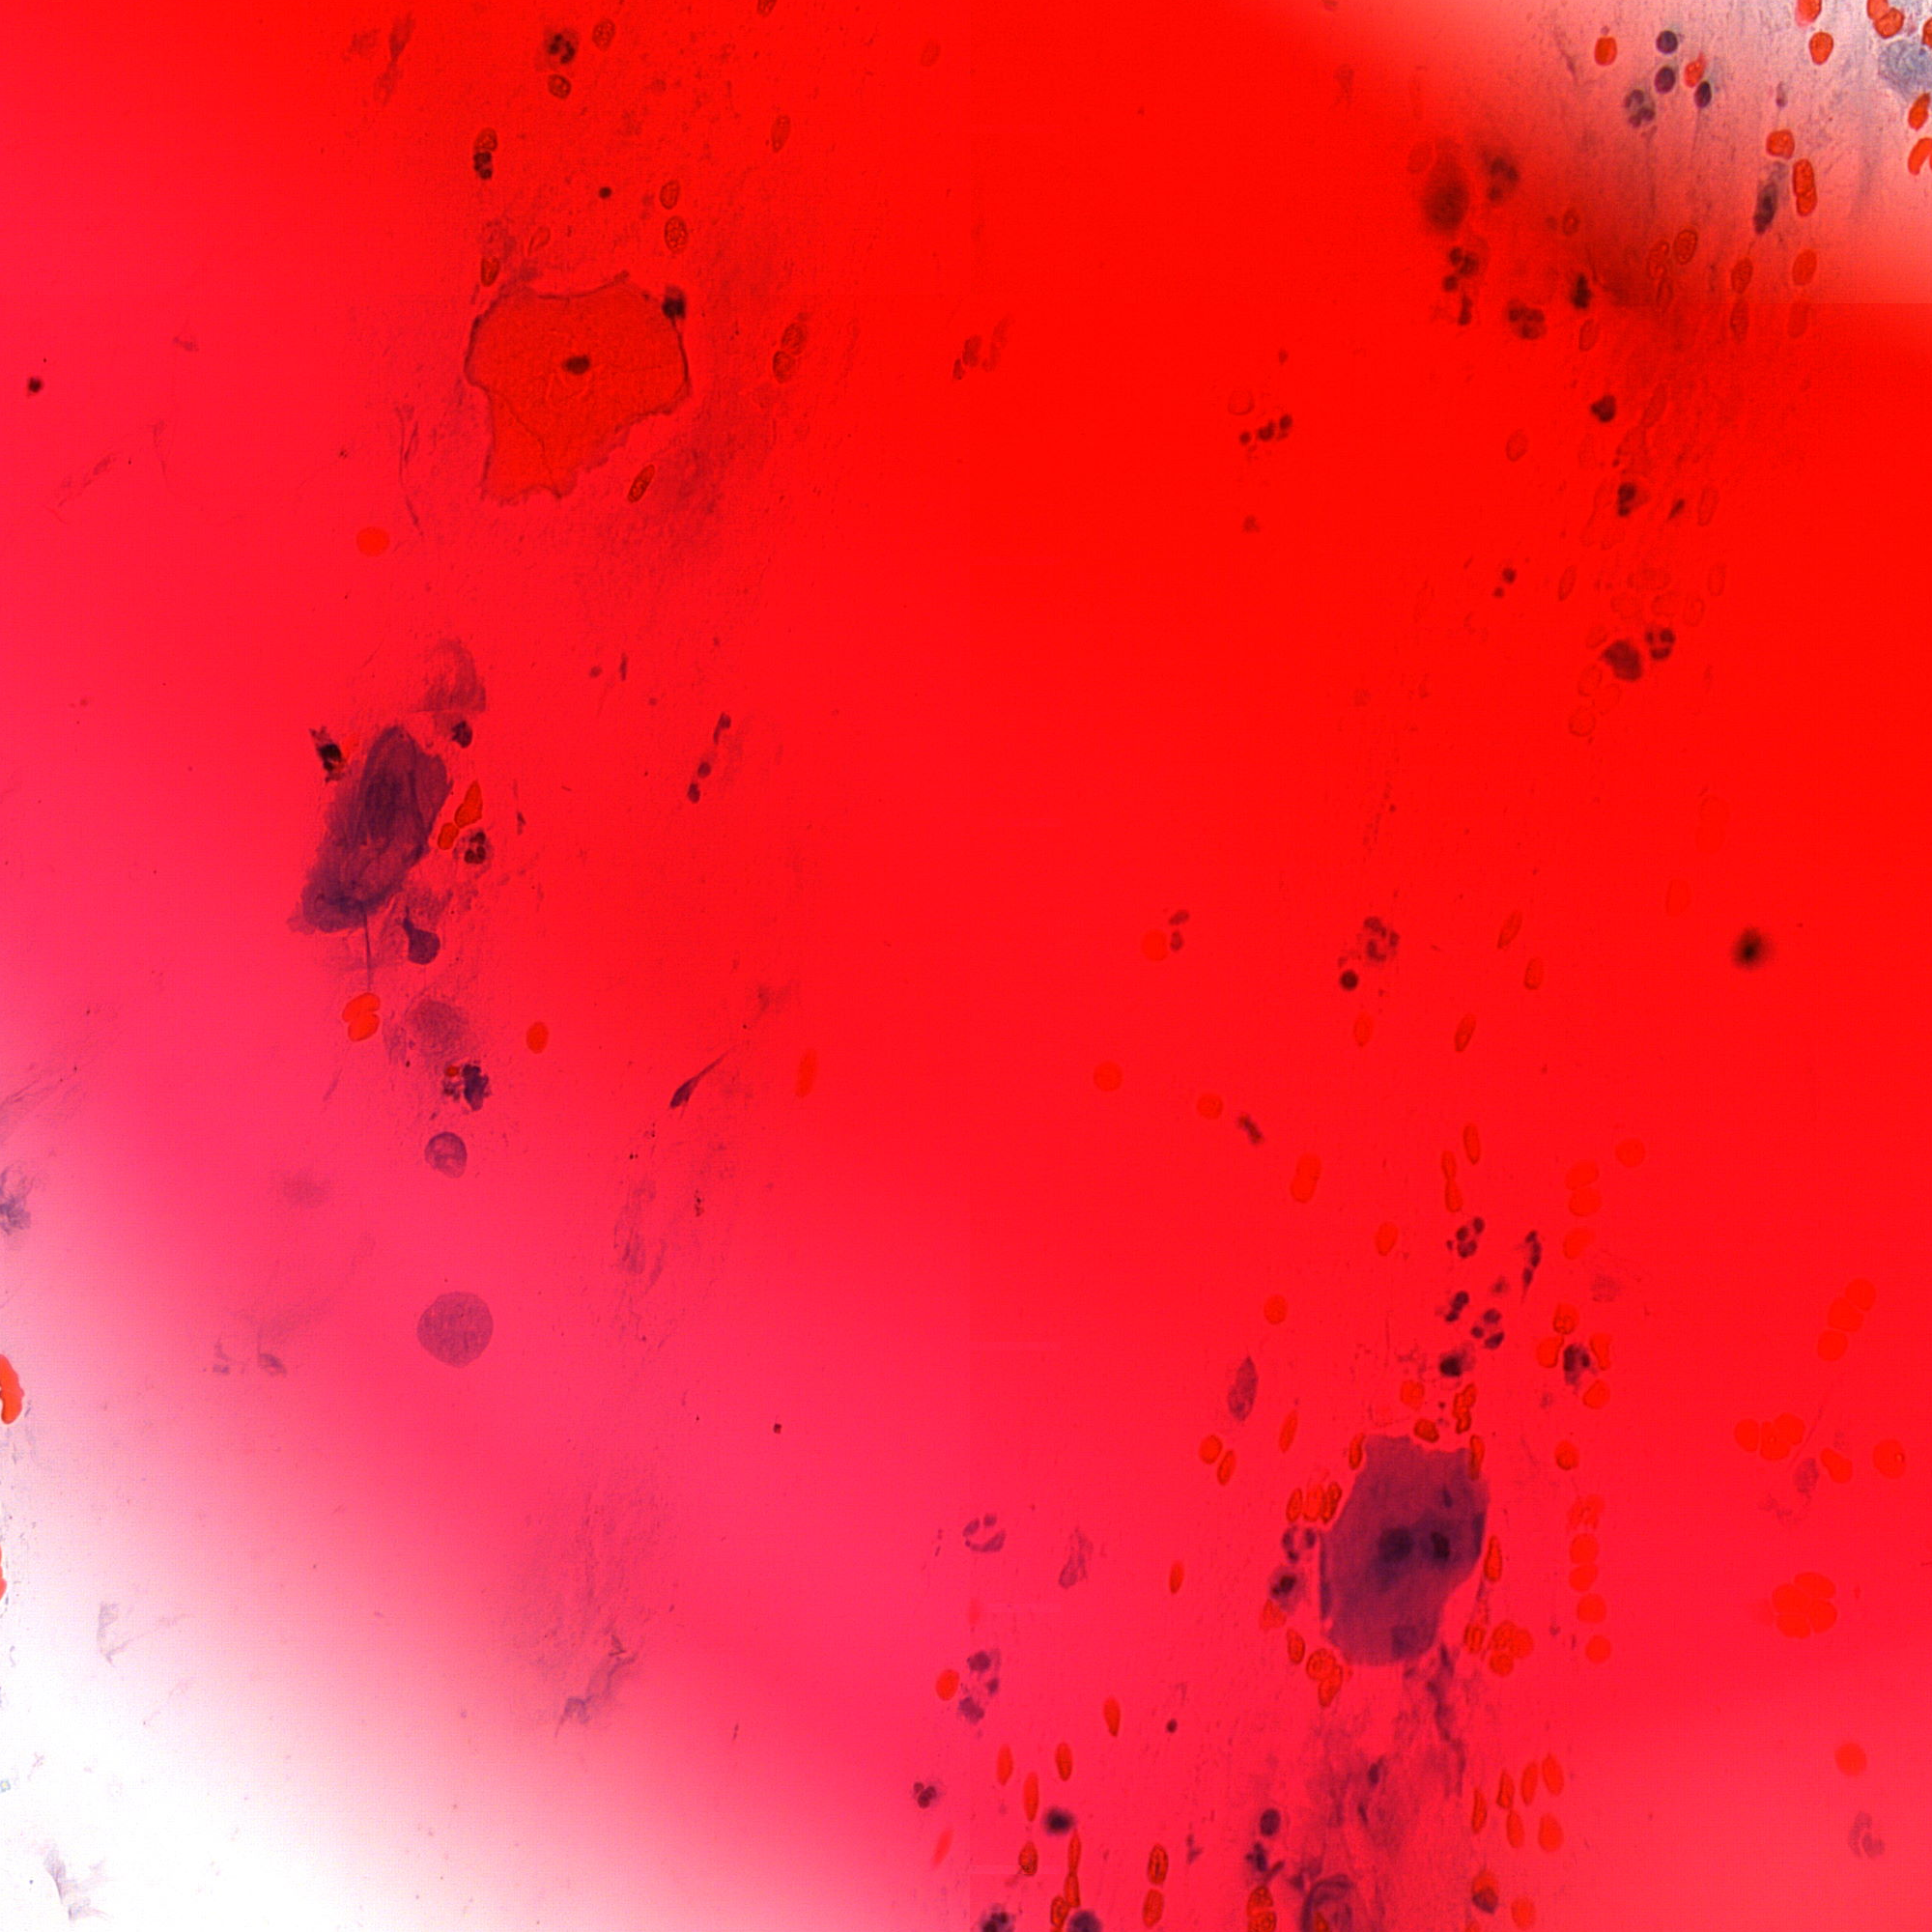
Digitized Pap smear, conventional preparation.
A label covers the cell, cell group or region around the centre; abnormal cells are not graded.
Read as unsuitable for assessment.